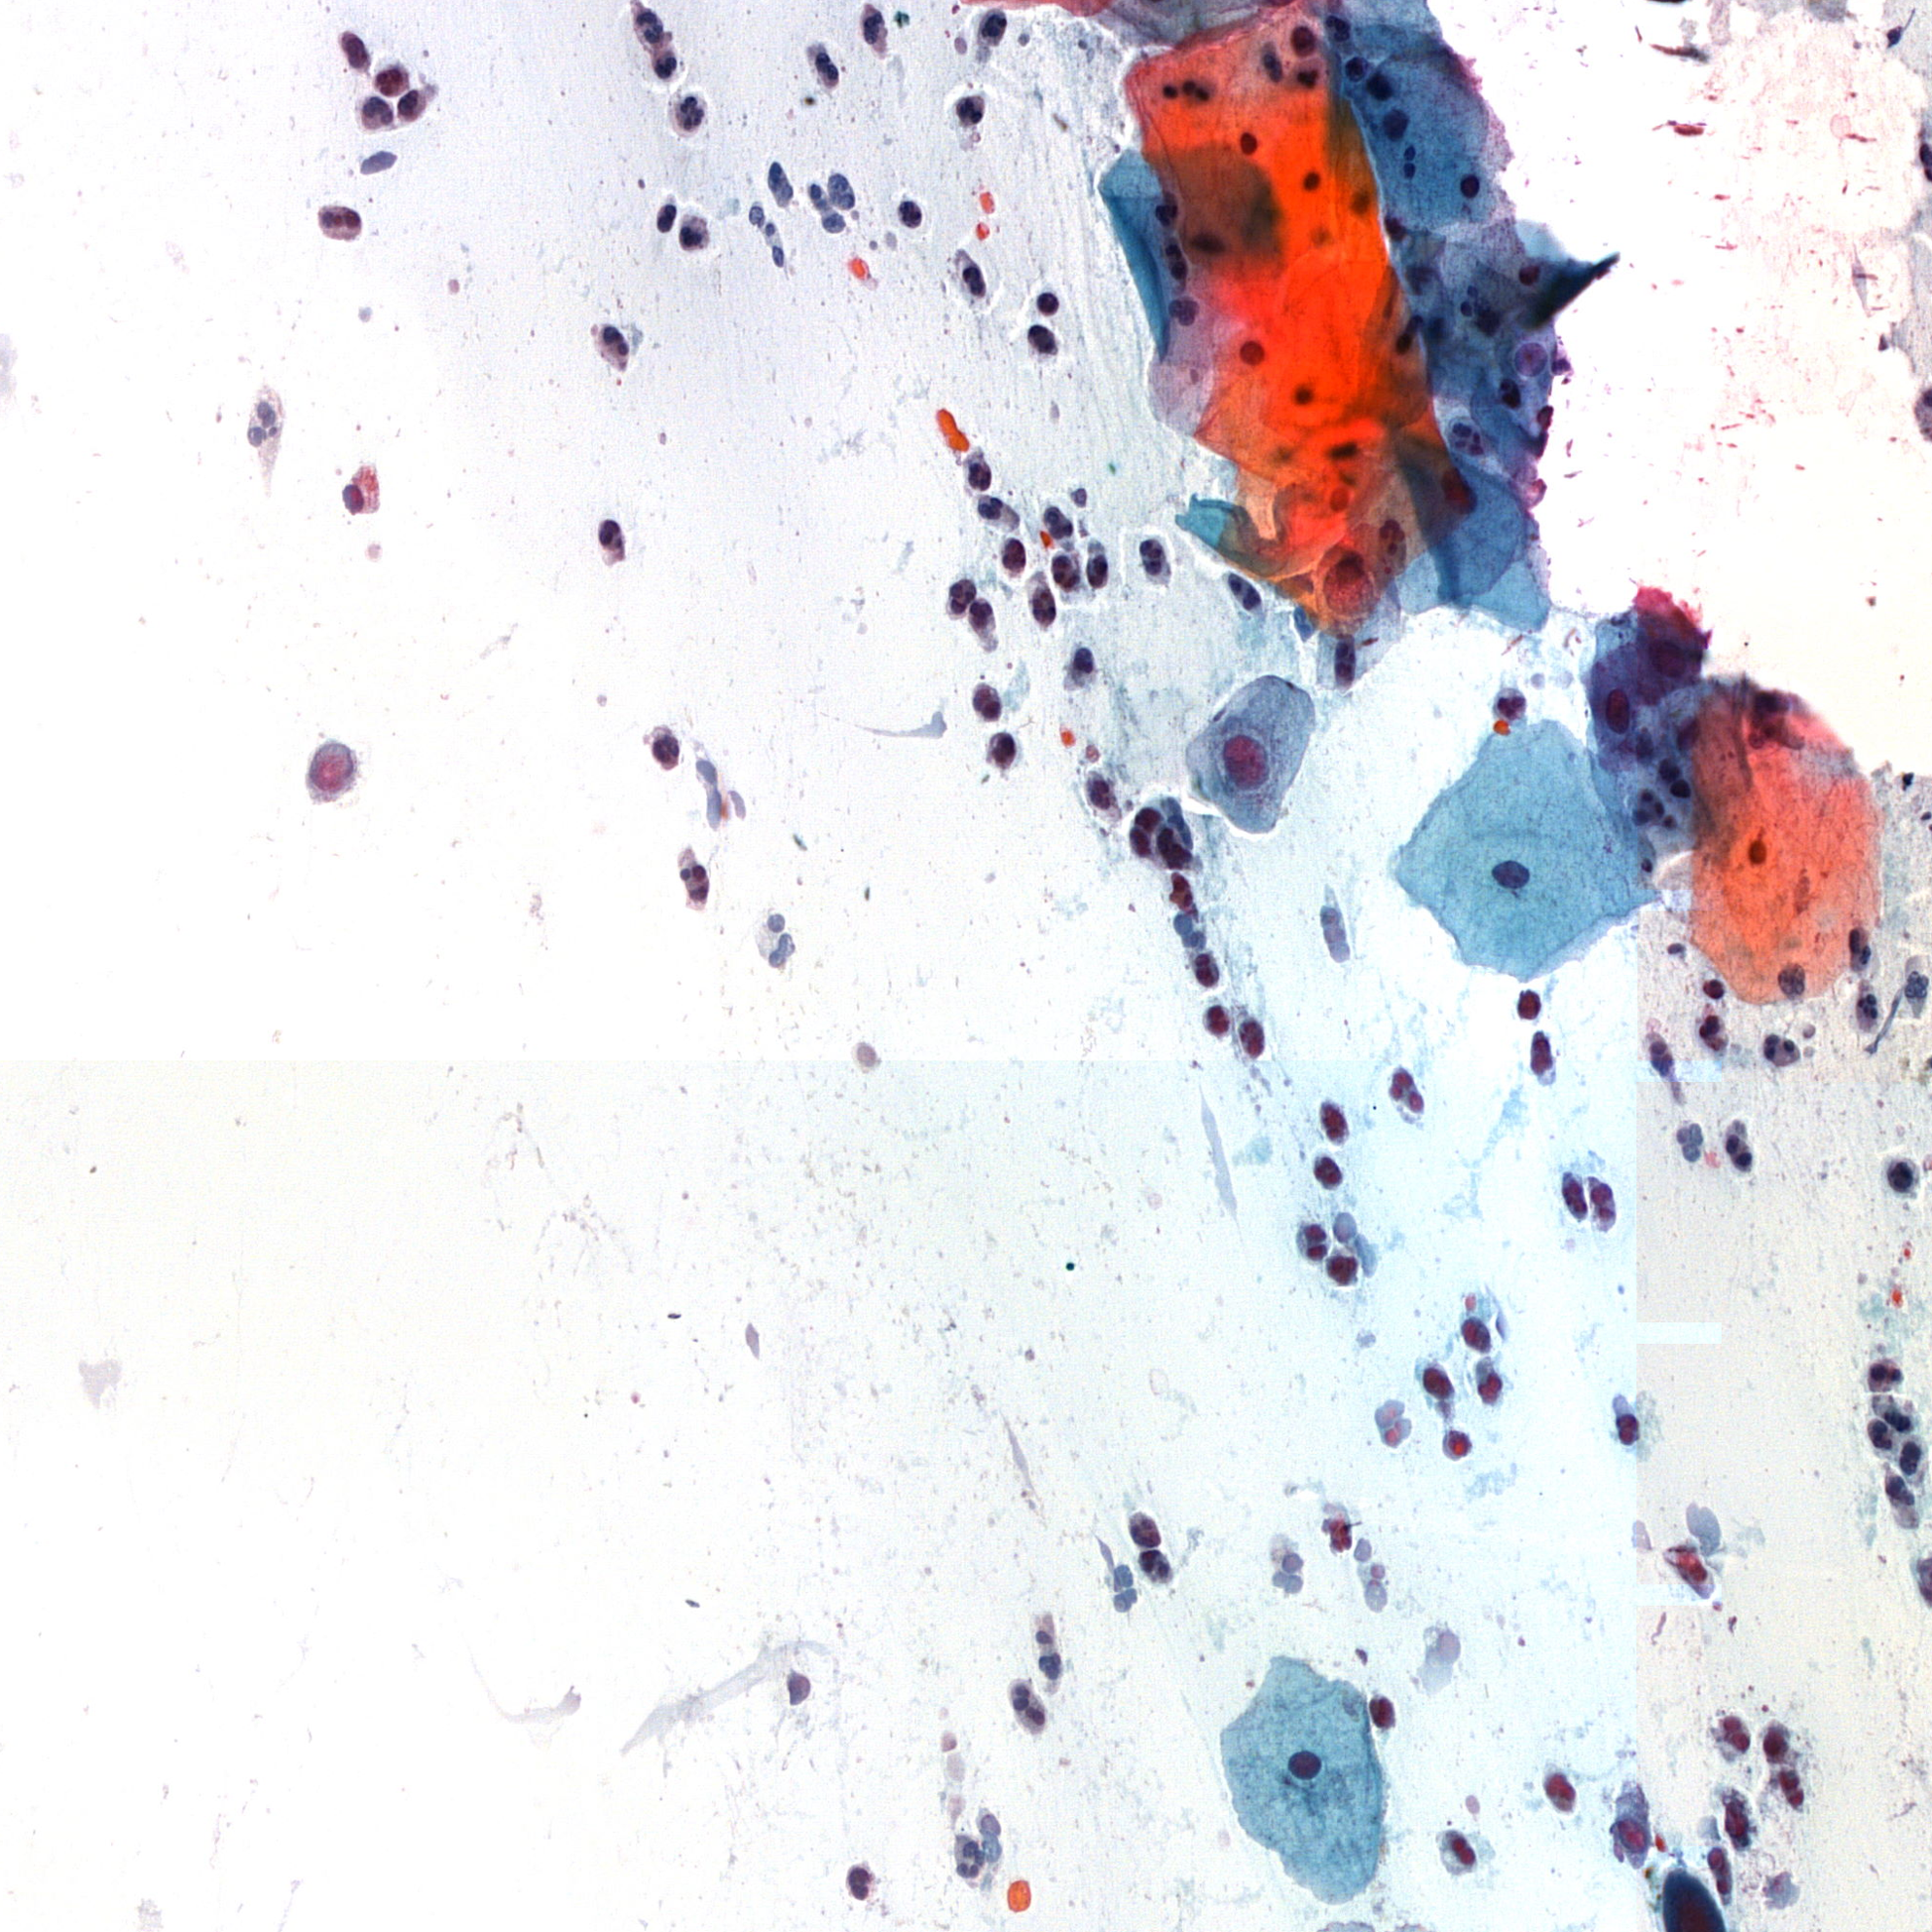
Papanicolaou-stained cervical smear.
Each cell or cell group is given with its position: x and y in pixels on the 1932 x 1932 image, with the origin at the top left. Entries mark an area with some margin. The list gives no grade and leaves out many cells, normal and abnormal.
Abnormal cells (epithelial cell abnormality): x=1249, y=754
No epithelial abnormality (NILM): x=1715, y=817; x=1519, y=851; x=1301, y=1750